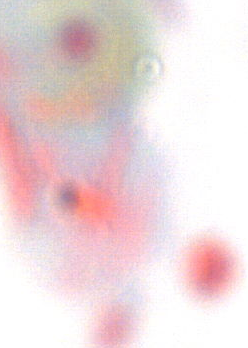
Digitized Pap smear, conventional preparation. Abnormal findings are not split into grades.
Not interpretable.